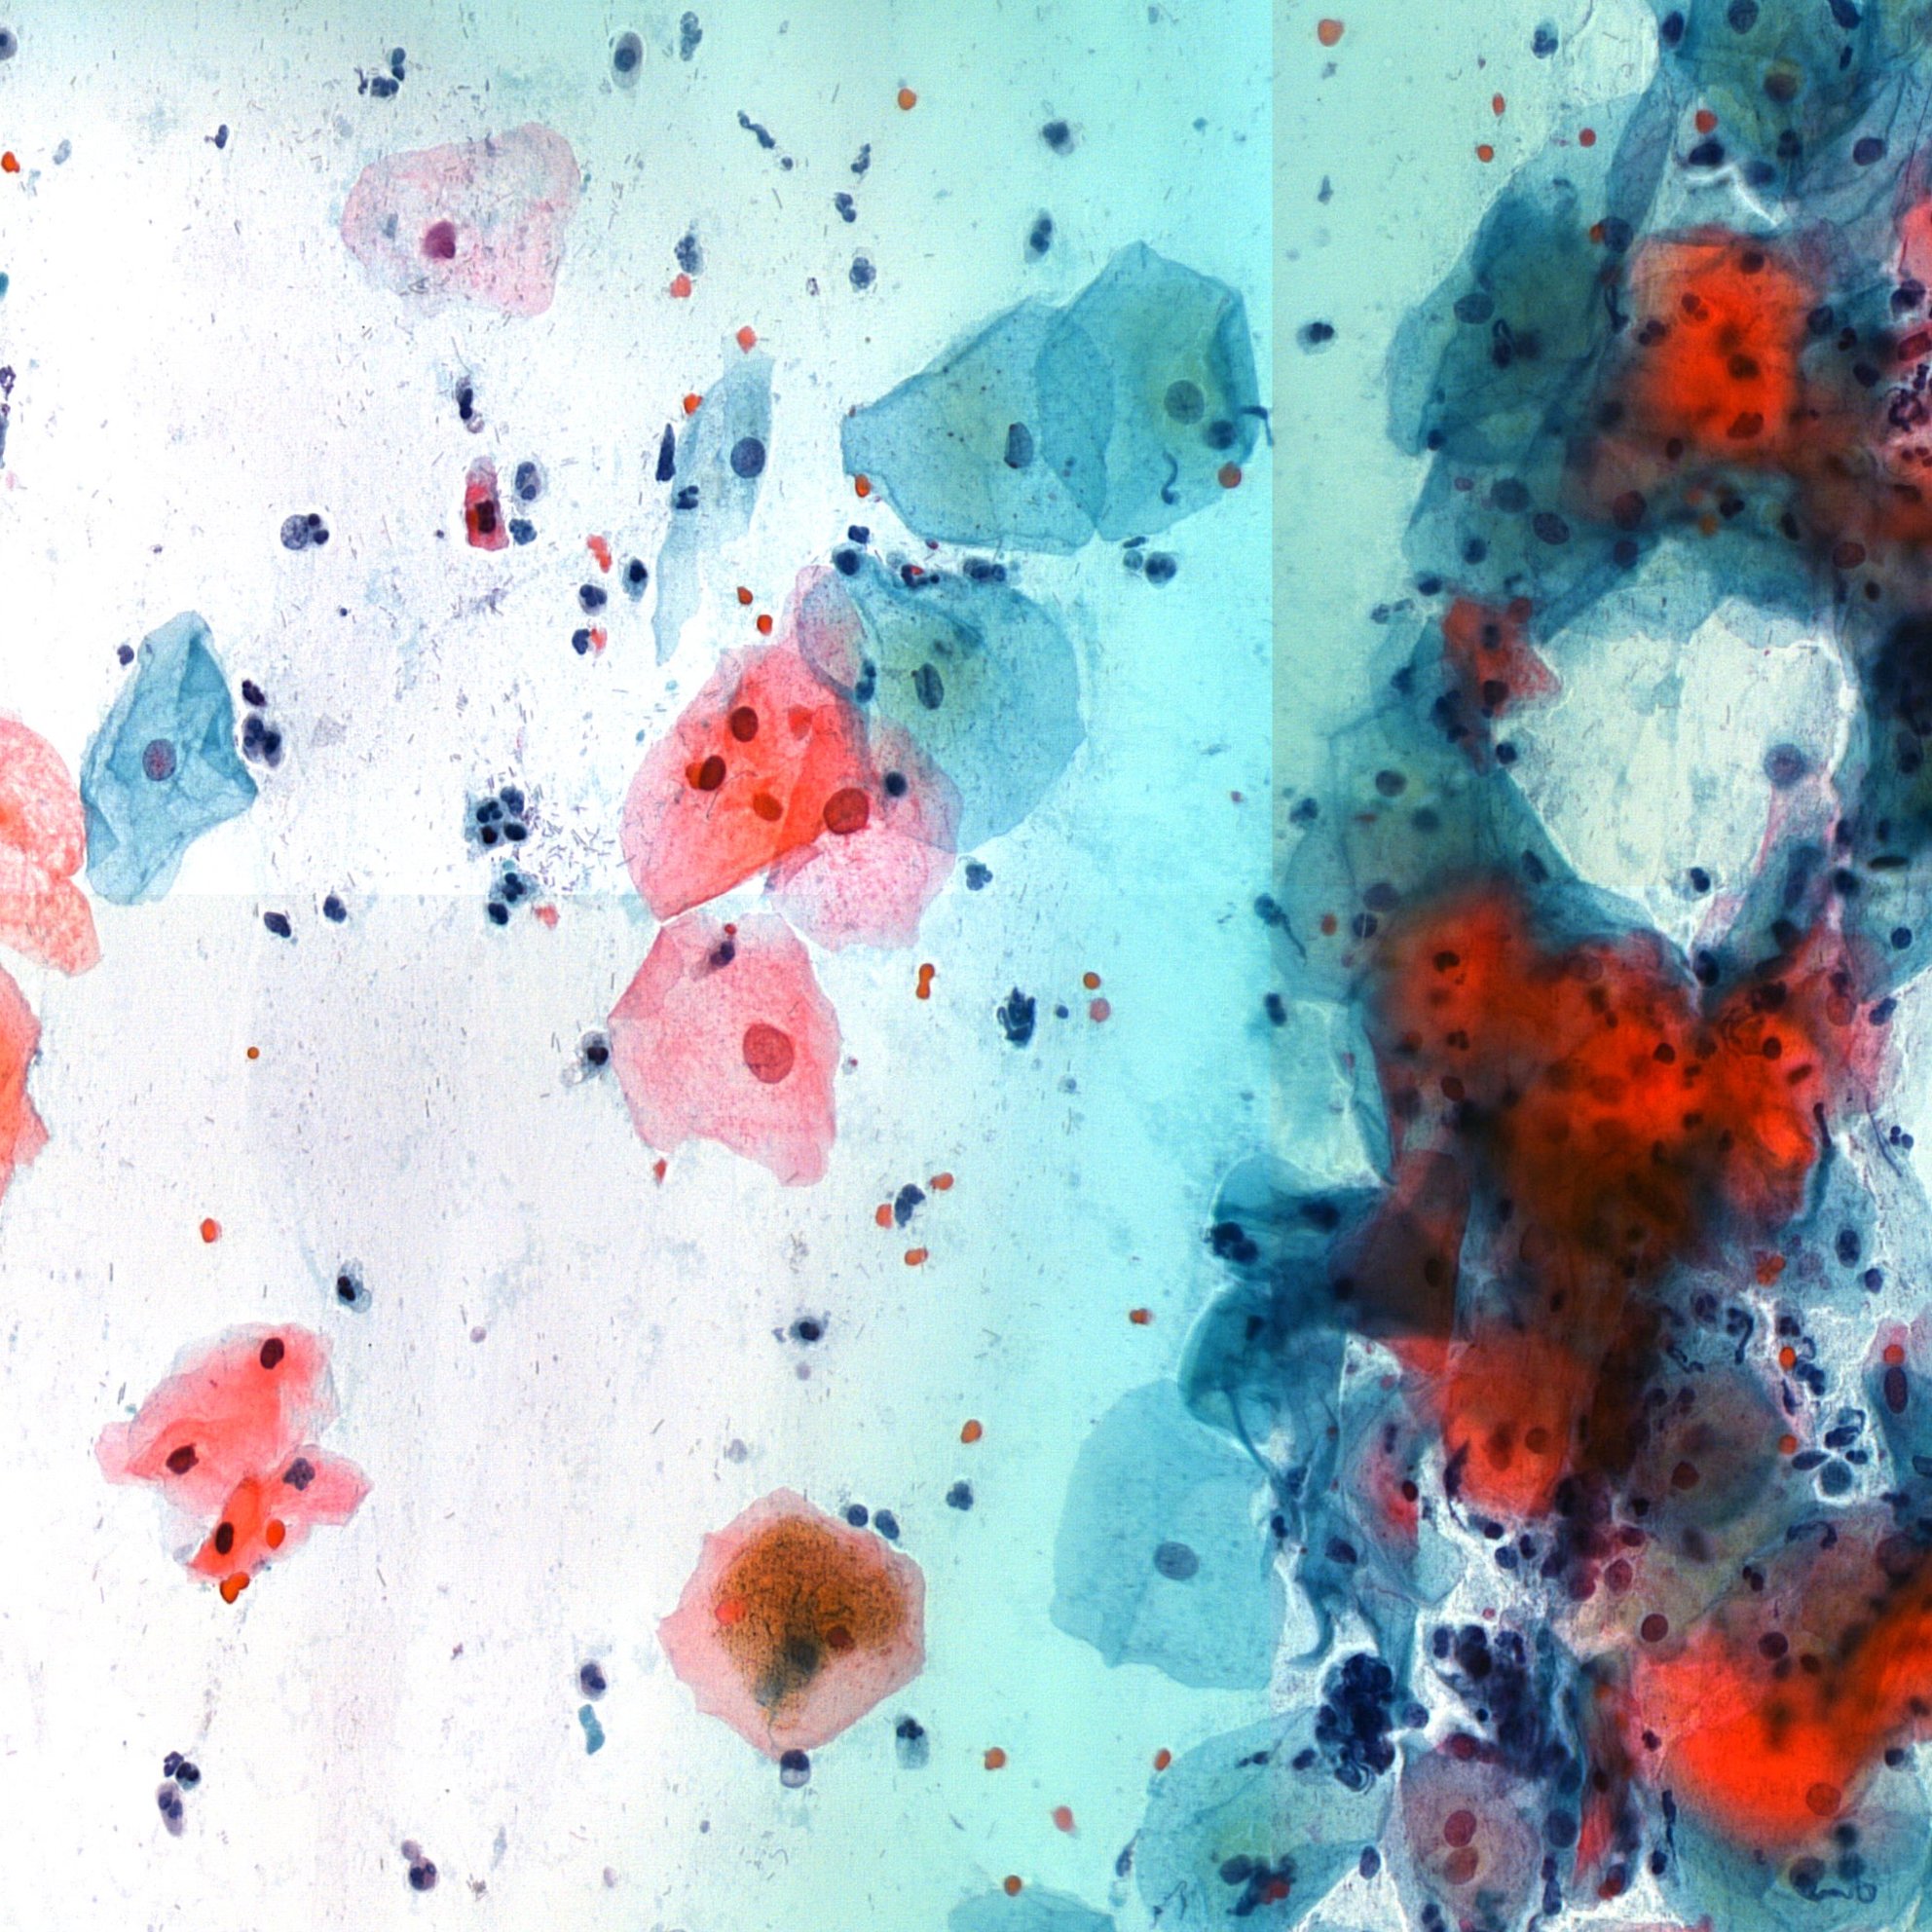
Papanicolaou-stained cervical smear.
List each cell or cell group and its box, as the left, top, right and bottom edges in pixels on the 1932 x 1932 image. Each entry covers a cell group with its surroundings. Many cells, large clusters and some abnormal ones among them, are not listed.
- left=581, top=1417, right=1010, bottom=1830: not suitable for evaluation